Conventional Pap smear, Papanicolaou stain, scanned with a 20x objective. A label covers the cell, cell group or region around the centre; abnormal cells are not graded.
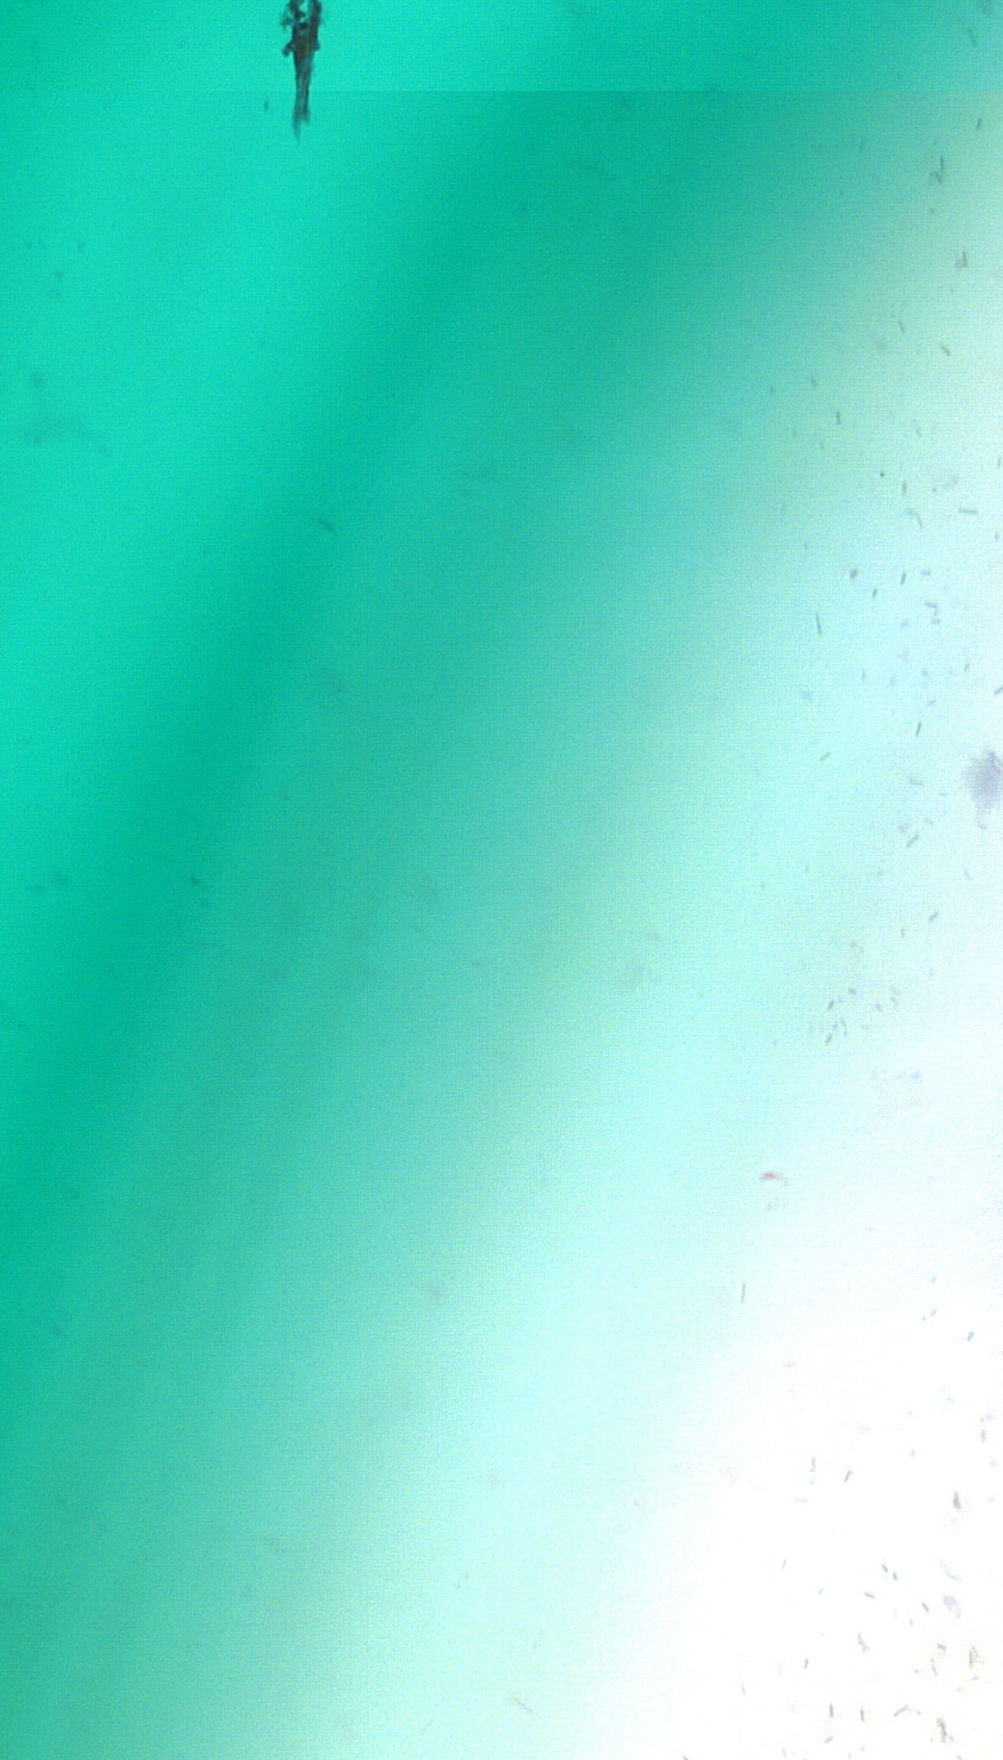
Classified as not suitable for evaluation.